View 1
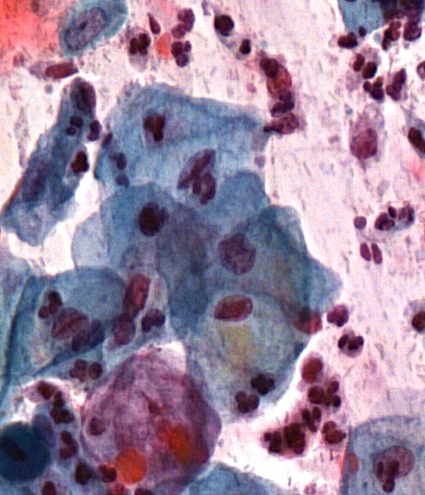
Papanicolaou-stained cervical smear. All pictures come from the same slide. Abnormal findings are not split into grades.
Screening result: normal, NILM
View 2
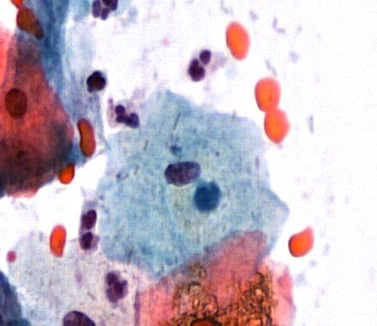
Screening result: normal, NILM
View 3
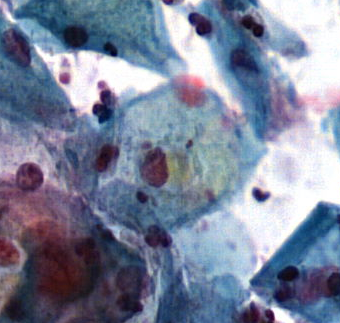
Screening result: normal, NILM
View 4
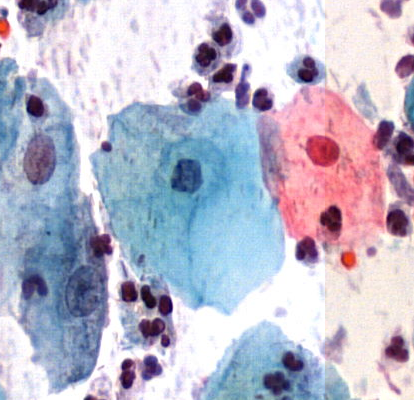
Screening result: normal, NILM
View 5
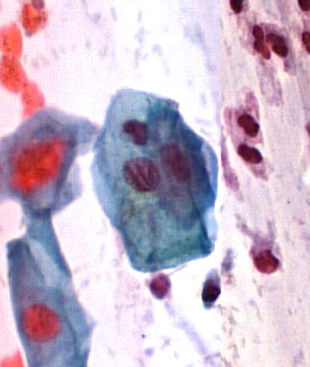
Screening result: normal, NILM